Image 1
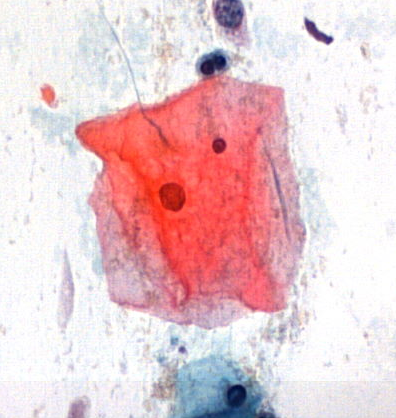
Conventional Pap smear, Papanicolaou stain, scanned with a 20x objective.
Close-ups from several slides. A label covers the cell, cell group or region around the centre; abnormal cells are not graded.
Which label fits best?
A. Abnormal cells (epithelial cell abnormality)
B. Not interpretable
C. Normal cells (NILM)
C. Normal cells (NILM)
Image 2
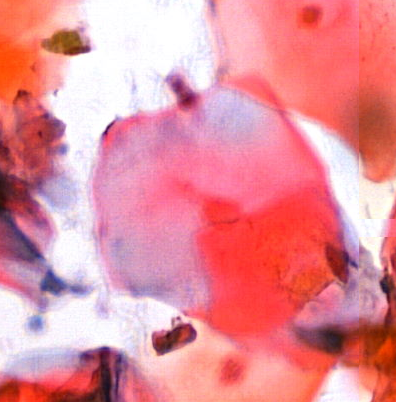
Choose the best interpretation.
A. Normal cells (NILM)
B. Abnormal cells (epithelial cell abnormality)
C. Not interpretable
A. Normal cells (NILM)